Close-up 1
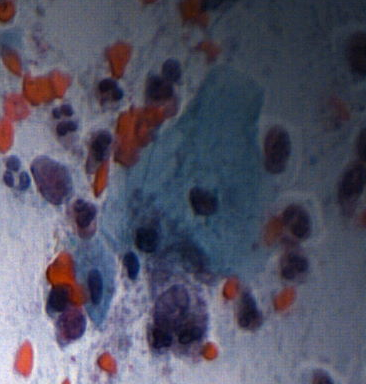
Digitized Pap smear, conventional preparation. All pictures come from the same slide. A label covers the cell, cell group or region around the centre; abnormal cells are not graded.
Classified as normal, NILM.
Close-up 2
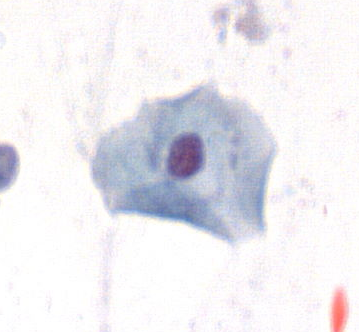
Read as normal, NILM.